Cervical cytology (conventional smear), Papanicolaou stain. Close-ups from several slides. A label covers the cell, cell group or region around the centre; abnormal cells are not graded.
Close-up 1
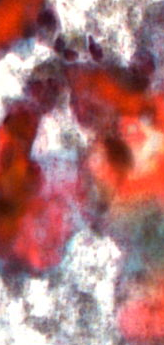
Classified as not suitable for evaluation.
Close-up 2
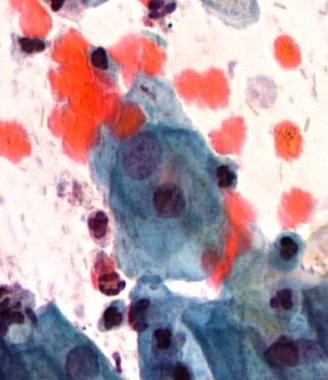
Interpretation: normal cells (NILM).
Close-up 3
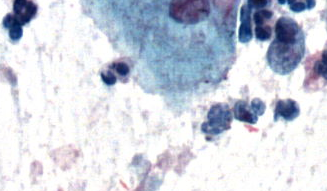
Not suitable for evaluation.
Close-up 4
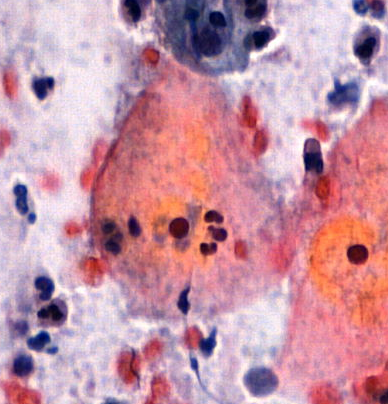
Seen here: normal cells (NILM).
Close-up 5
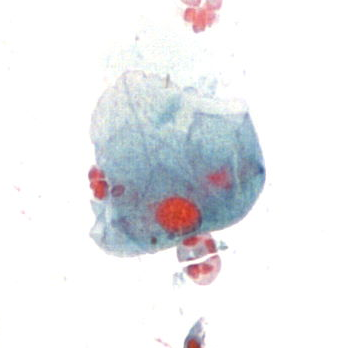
Read as normal cells (NILM).
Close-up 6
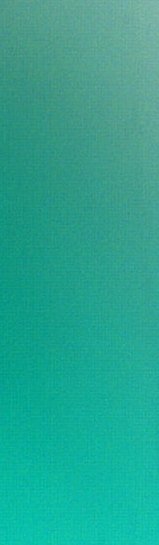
Not suitable for evaluation.
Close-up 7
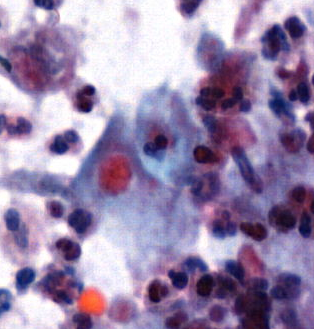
Seen here: not suitable for evaluation.
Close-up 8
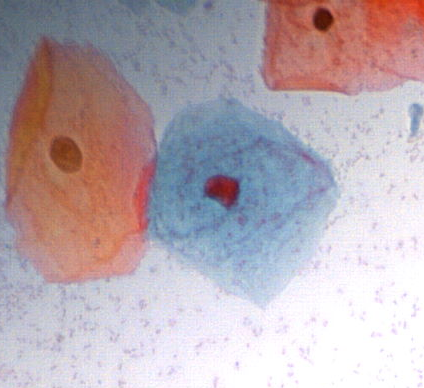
Read as normal cells (NILM).